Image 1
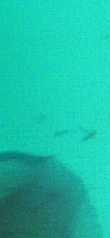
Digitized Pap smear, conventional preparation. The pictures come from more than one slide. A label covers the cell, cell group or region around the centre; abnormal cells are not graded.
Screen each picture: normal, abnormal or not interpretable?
Read as unsuitable for assessment.
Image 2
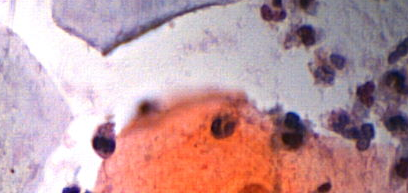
No epithelial abnormality (NILM).
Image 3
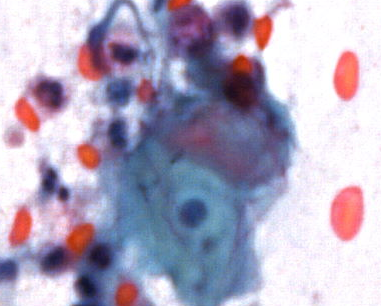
No epithelial abnormality (NILM).
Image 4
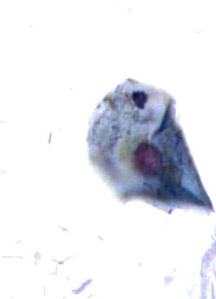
Read as no epithelial abnormality (NILM).
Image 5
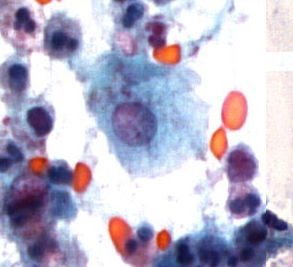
Classified as epithelial cell abnormality.